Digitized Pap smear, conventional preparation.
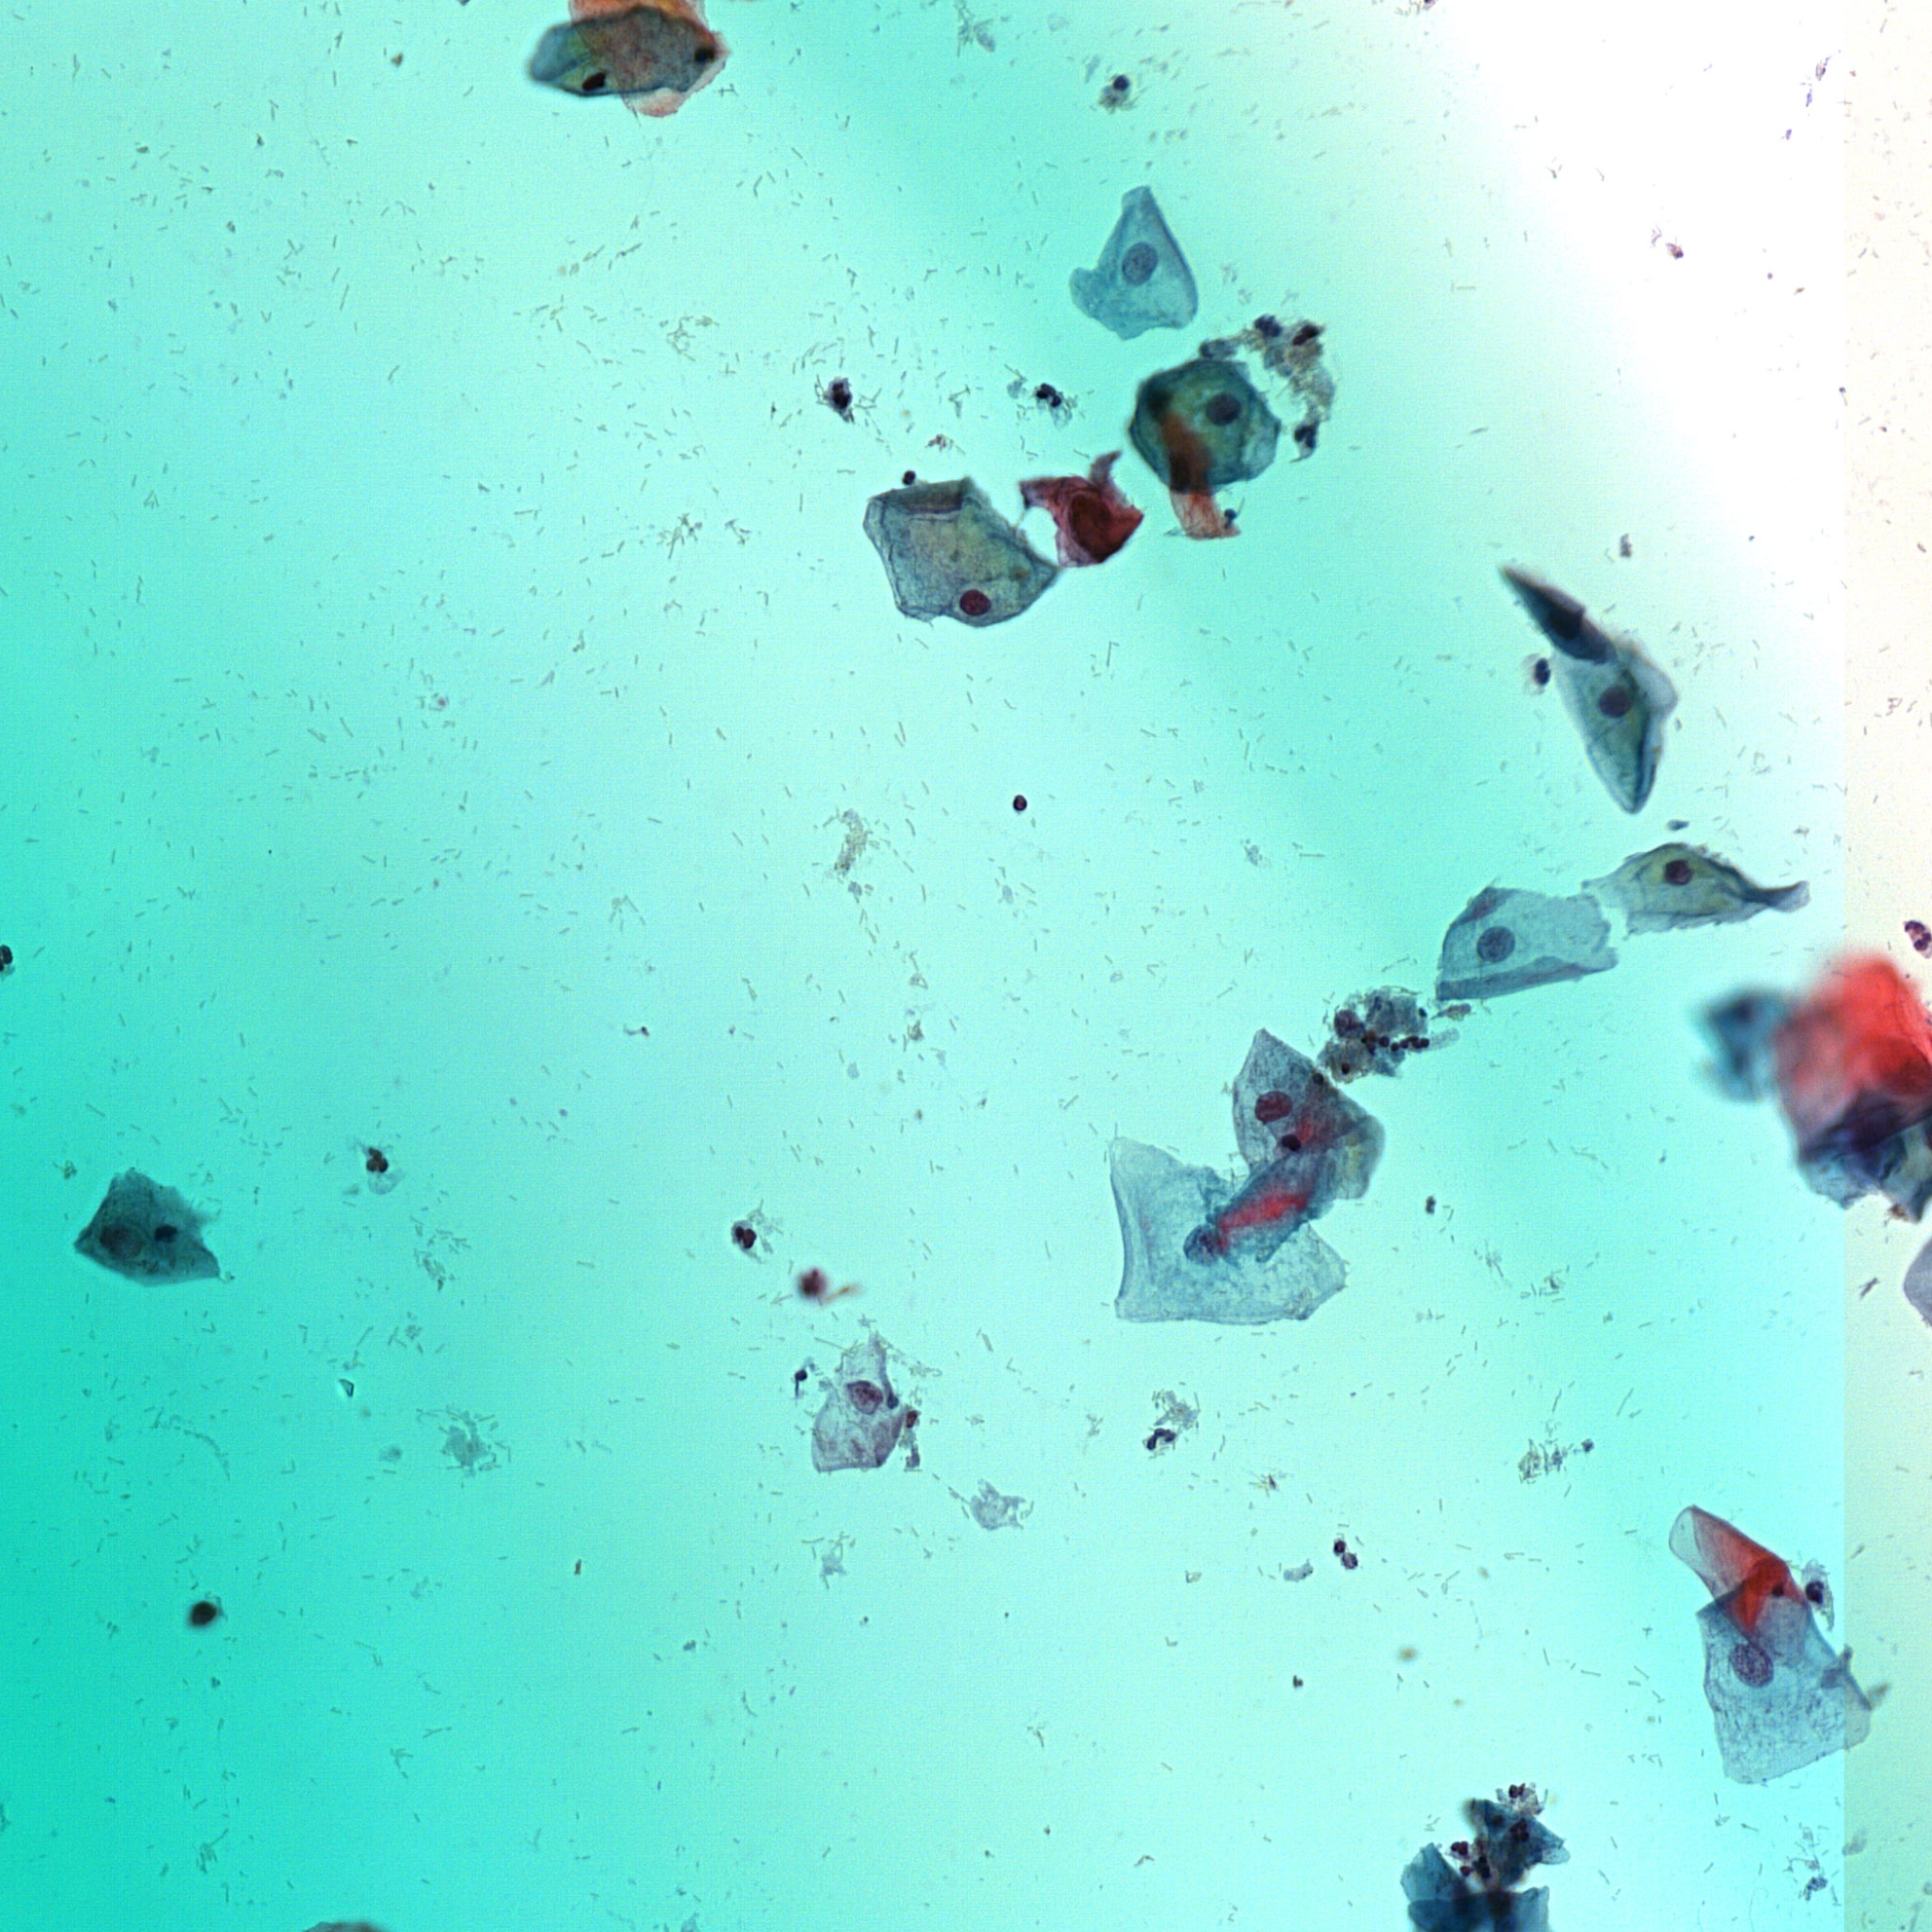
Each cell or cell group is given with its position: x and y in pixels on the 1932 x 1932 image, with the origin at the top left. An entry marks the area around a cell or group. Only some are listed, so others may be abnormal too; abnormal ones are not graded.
1. Normal cells (NILM): x=1614, y=711
2. Normal cells (NILM): x=1692, y=887
3. Normal cells (NILM): x=1492, y=954